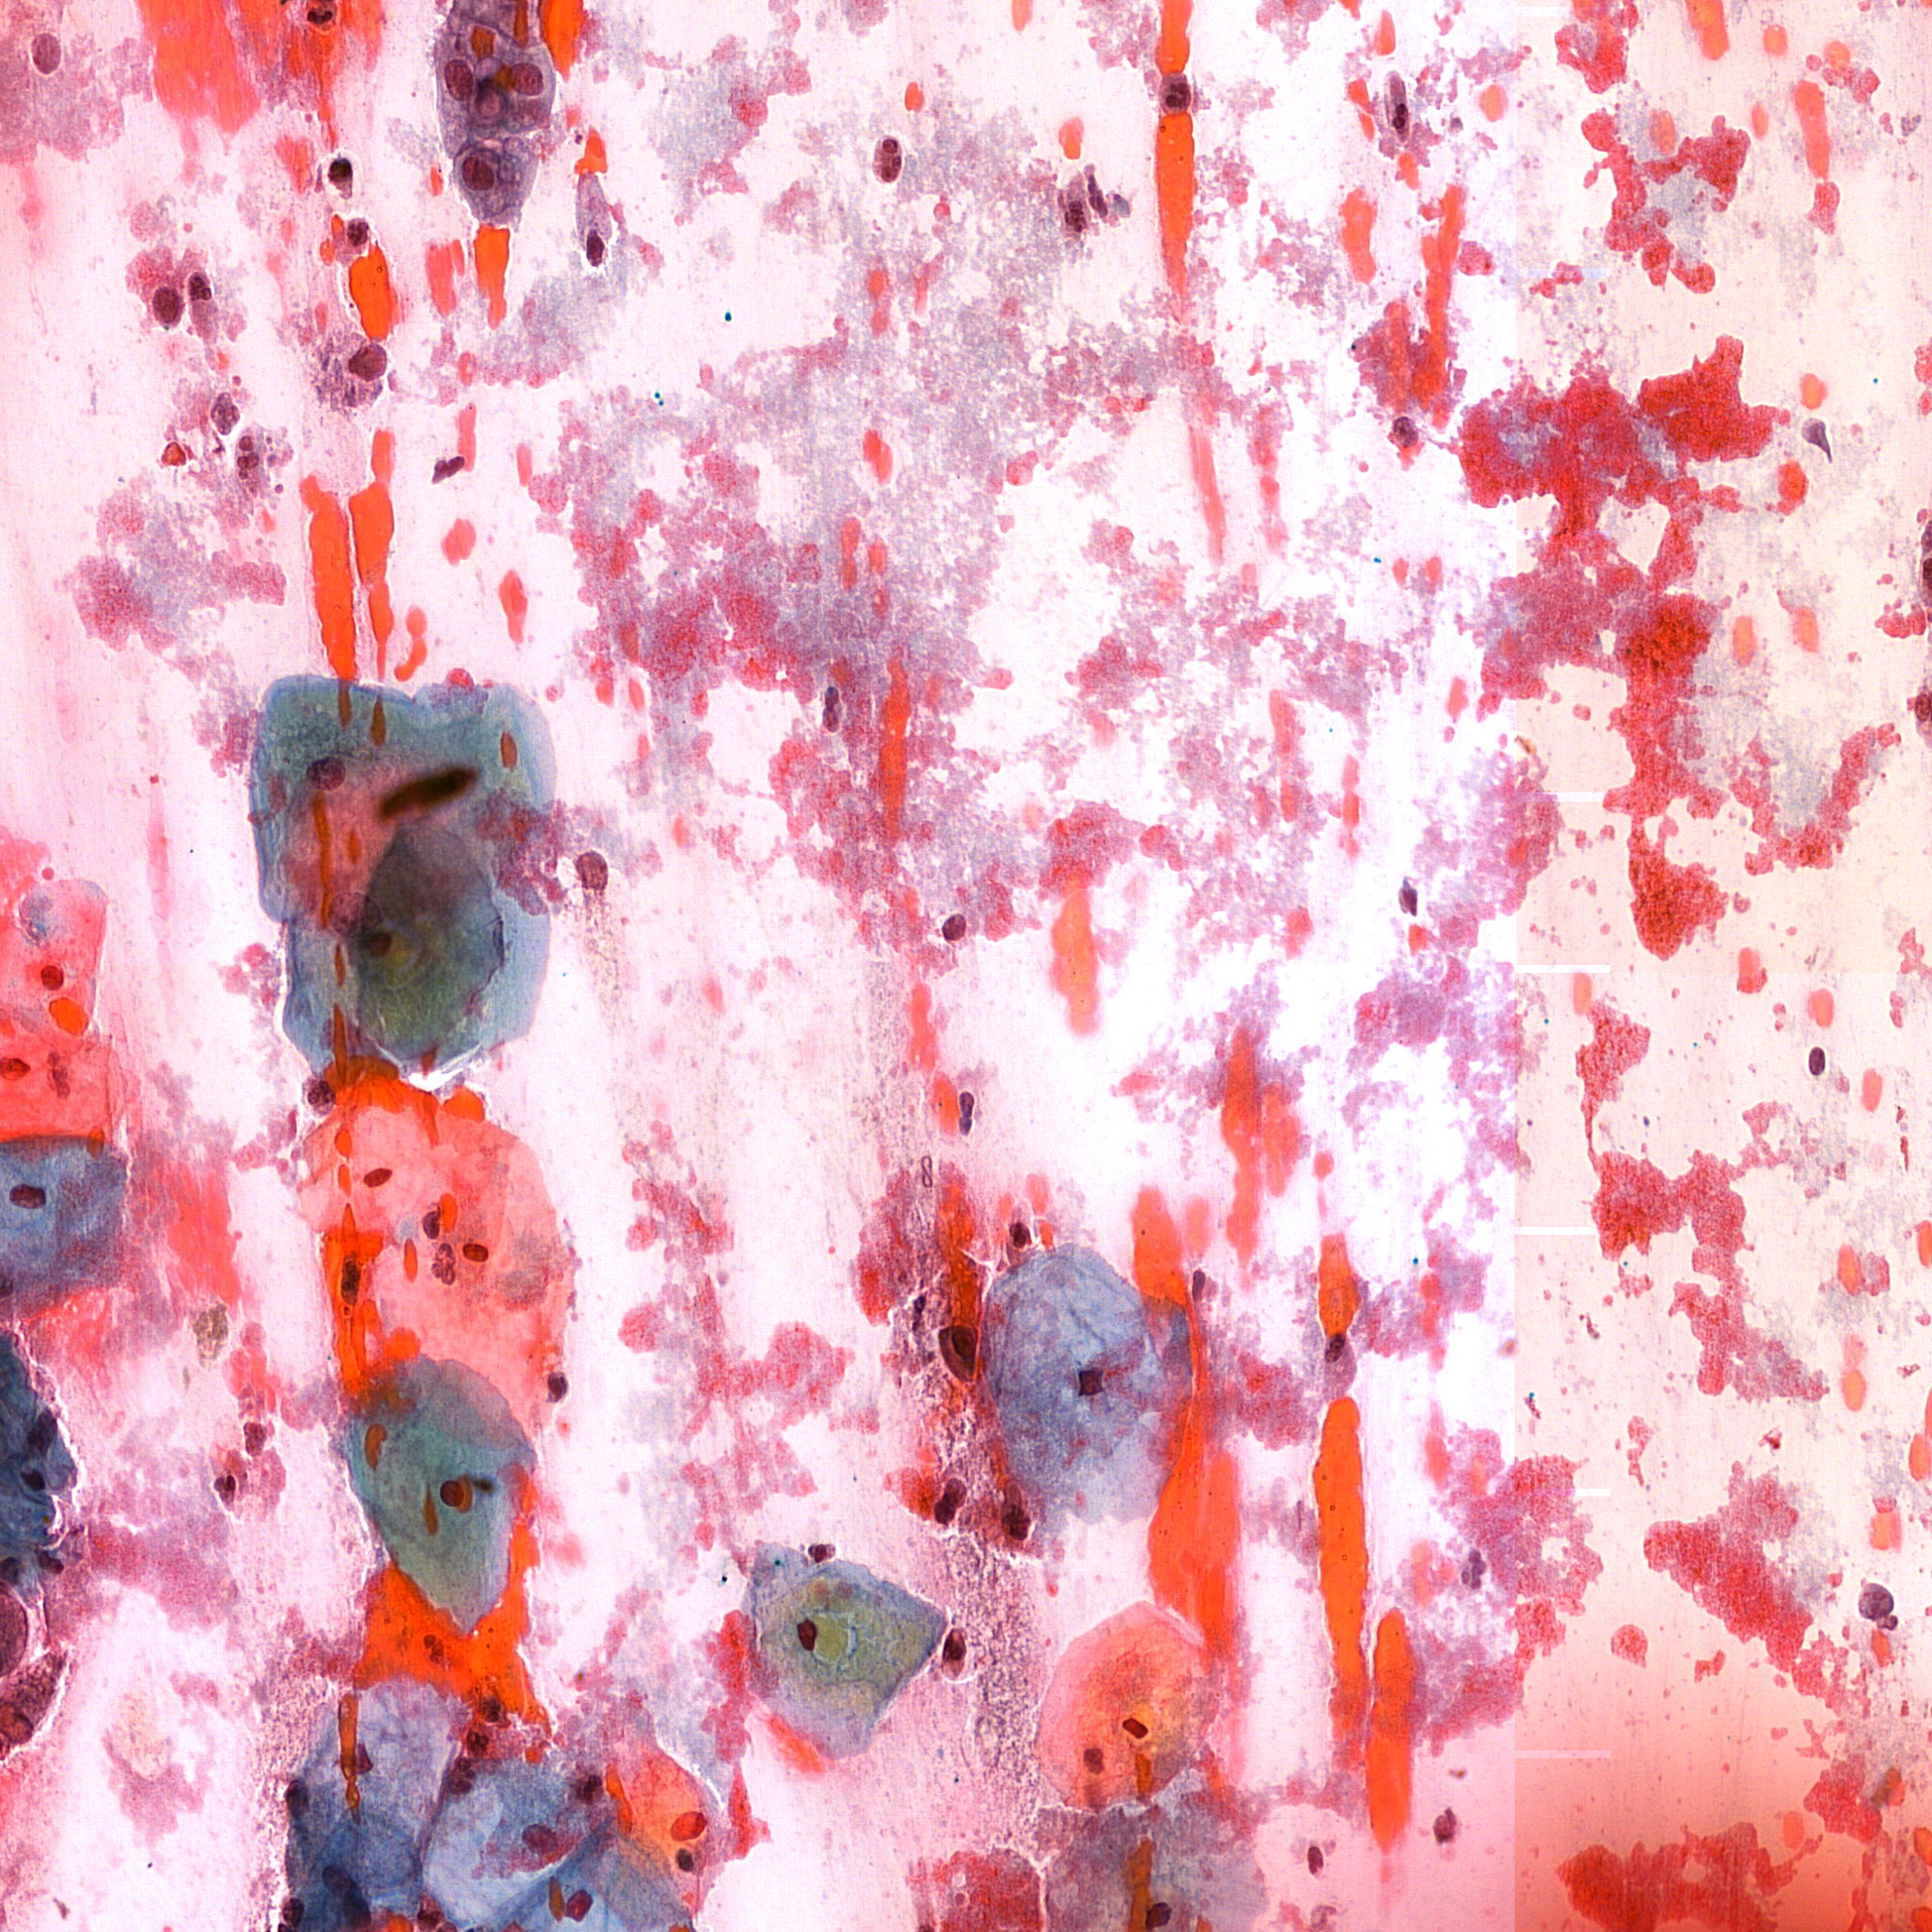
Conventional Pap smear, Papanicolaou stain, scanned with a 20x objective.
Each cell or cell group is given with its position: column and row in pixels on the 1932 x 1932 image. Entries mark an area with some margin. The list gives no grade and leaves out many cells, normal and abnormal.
- column 83, row 1222: normal cells (NILM)
- column 1086, row 1382: normal cells (NILM)
- column 444, row 1489: normal cells (NILM)
- column 839, row 1647: normal cells (NILM)